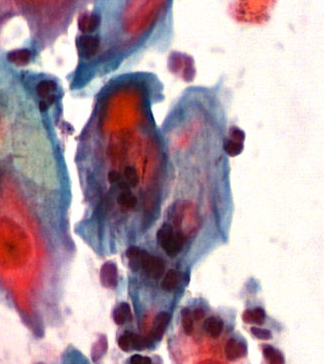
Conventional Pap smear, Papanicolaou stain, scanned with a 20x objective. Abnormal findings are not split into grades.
Read as negative for intraepithelial lesion or malignancy (NILM).